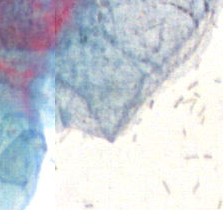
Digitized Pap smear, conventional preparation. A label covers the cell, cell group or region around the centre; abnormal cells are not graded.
{"screening_result": "not interpretable"}